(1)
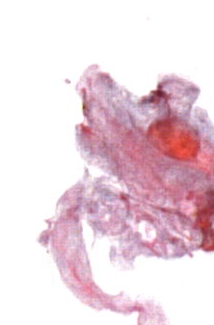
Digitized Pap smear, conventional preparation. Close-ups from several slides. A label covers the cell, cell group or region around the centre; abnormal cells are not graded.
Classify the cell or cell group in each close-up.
Interpretation: abnormal epithelial cells.
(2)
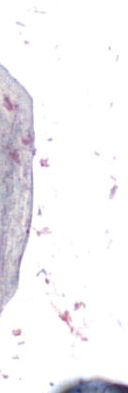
Read as not suitable for evaluation.
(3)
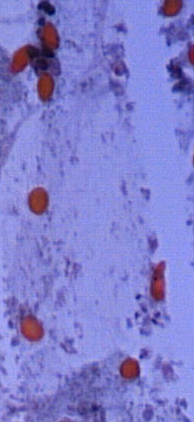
Seen here: not suitable for evaluation.
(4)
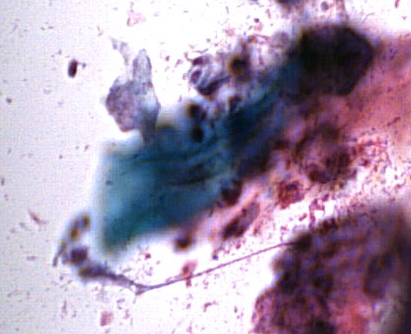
Classified as not suitable for evaluation.
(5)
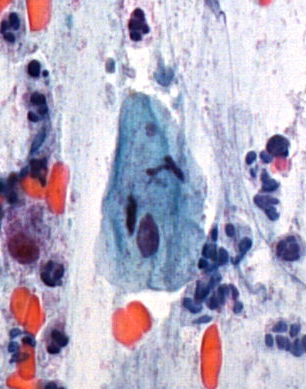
Read as normal, NILM.
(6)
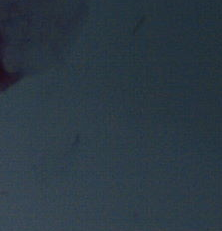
Classified as not suitable for evaluation.
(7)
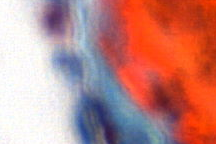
Interpretation: not suitable for evaluation.
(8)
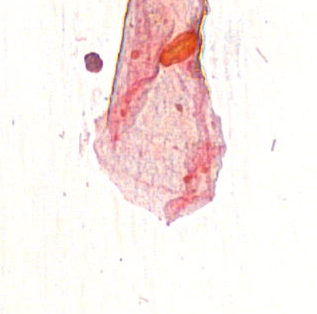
Interpretation: not suitable for evaluation.